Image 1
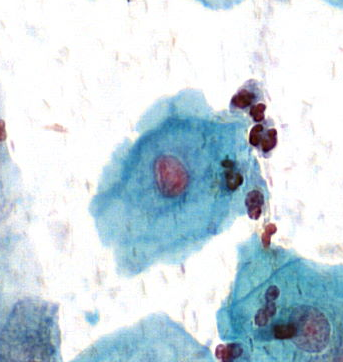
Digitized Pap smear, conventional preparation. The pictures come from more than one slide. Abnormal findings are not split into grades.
Screening result: normal, NILM
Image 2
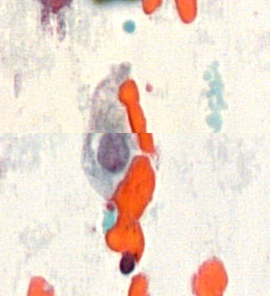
Screening result: normal, NILM
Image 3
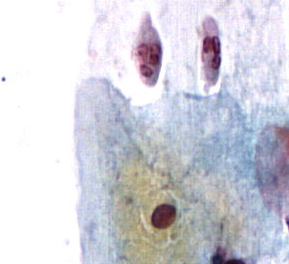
Screening result: normal, NILM